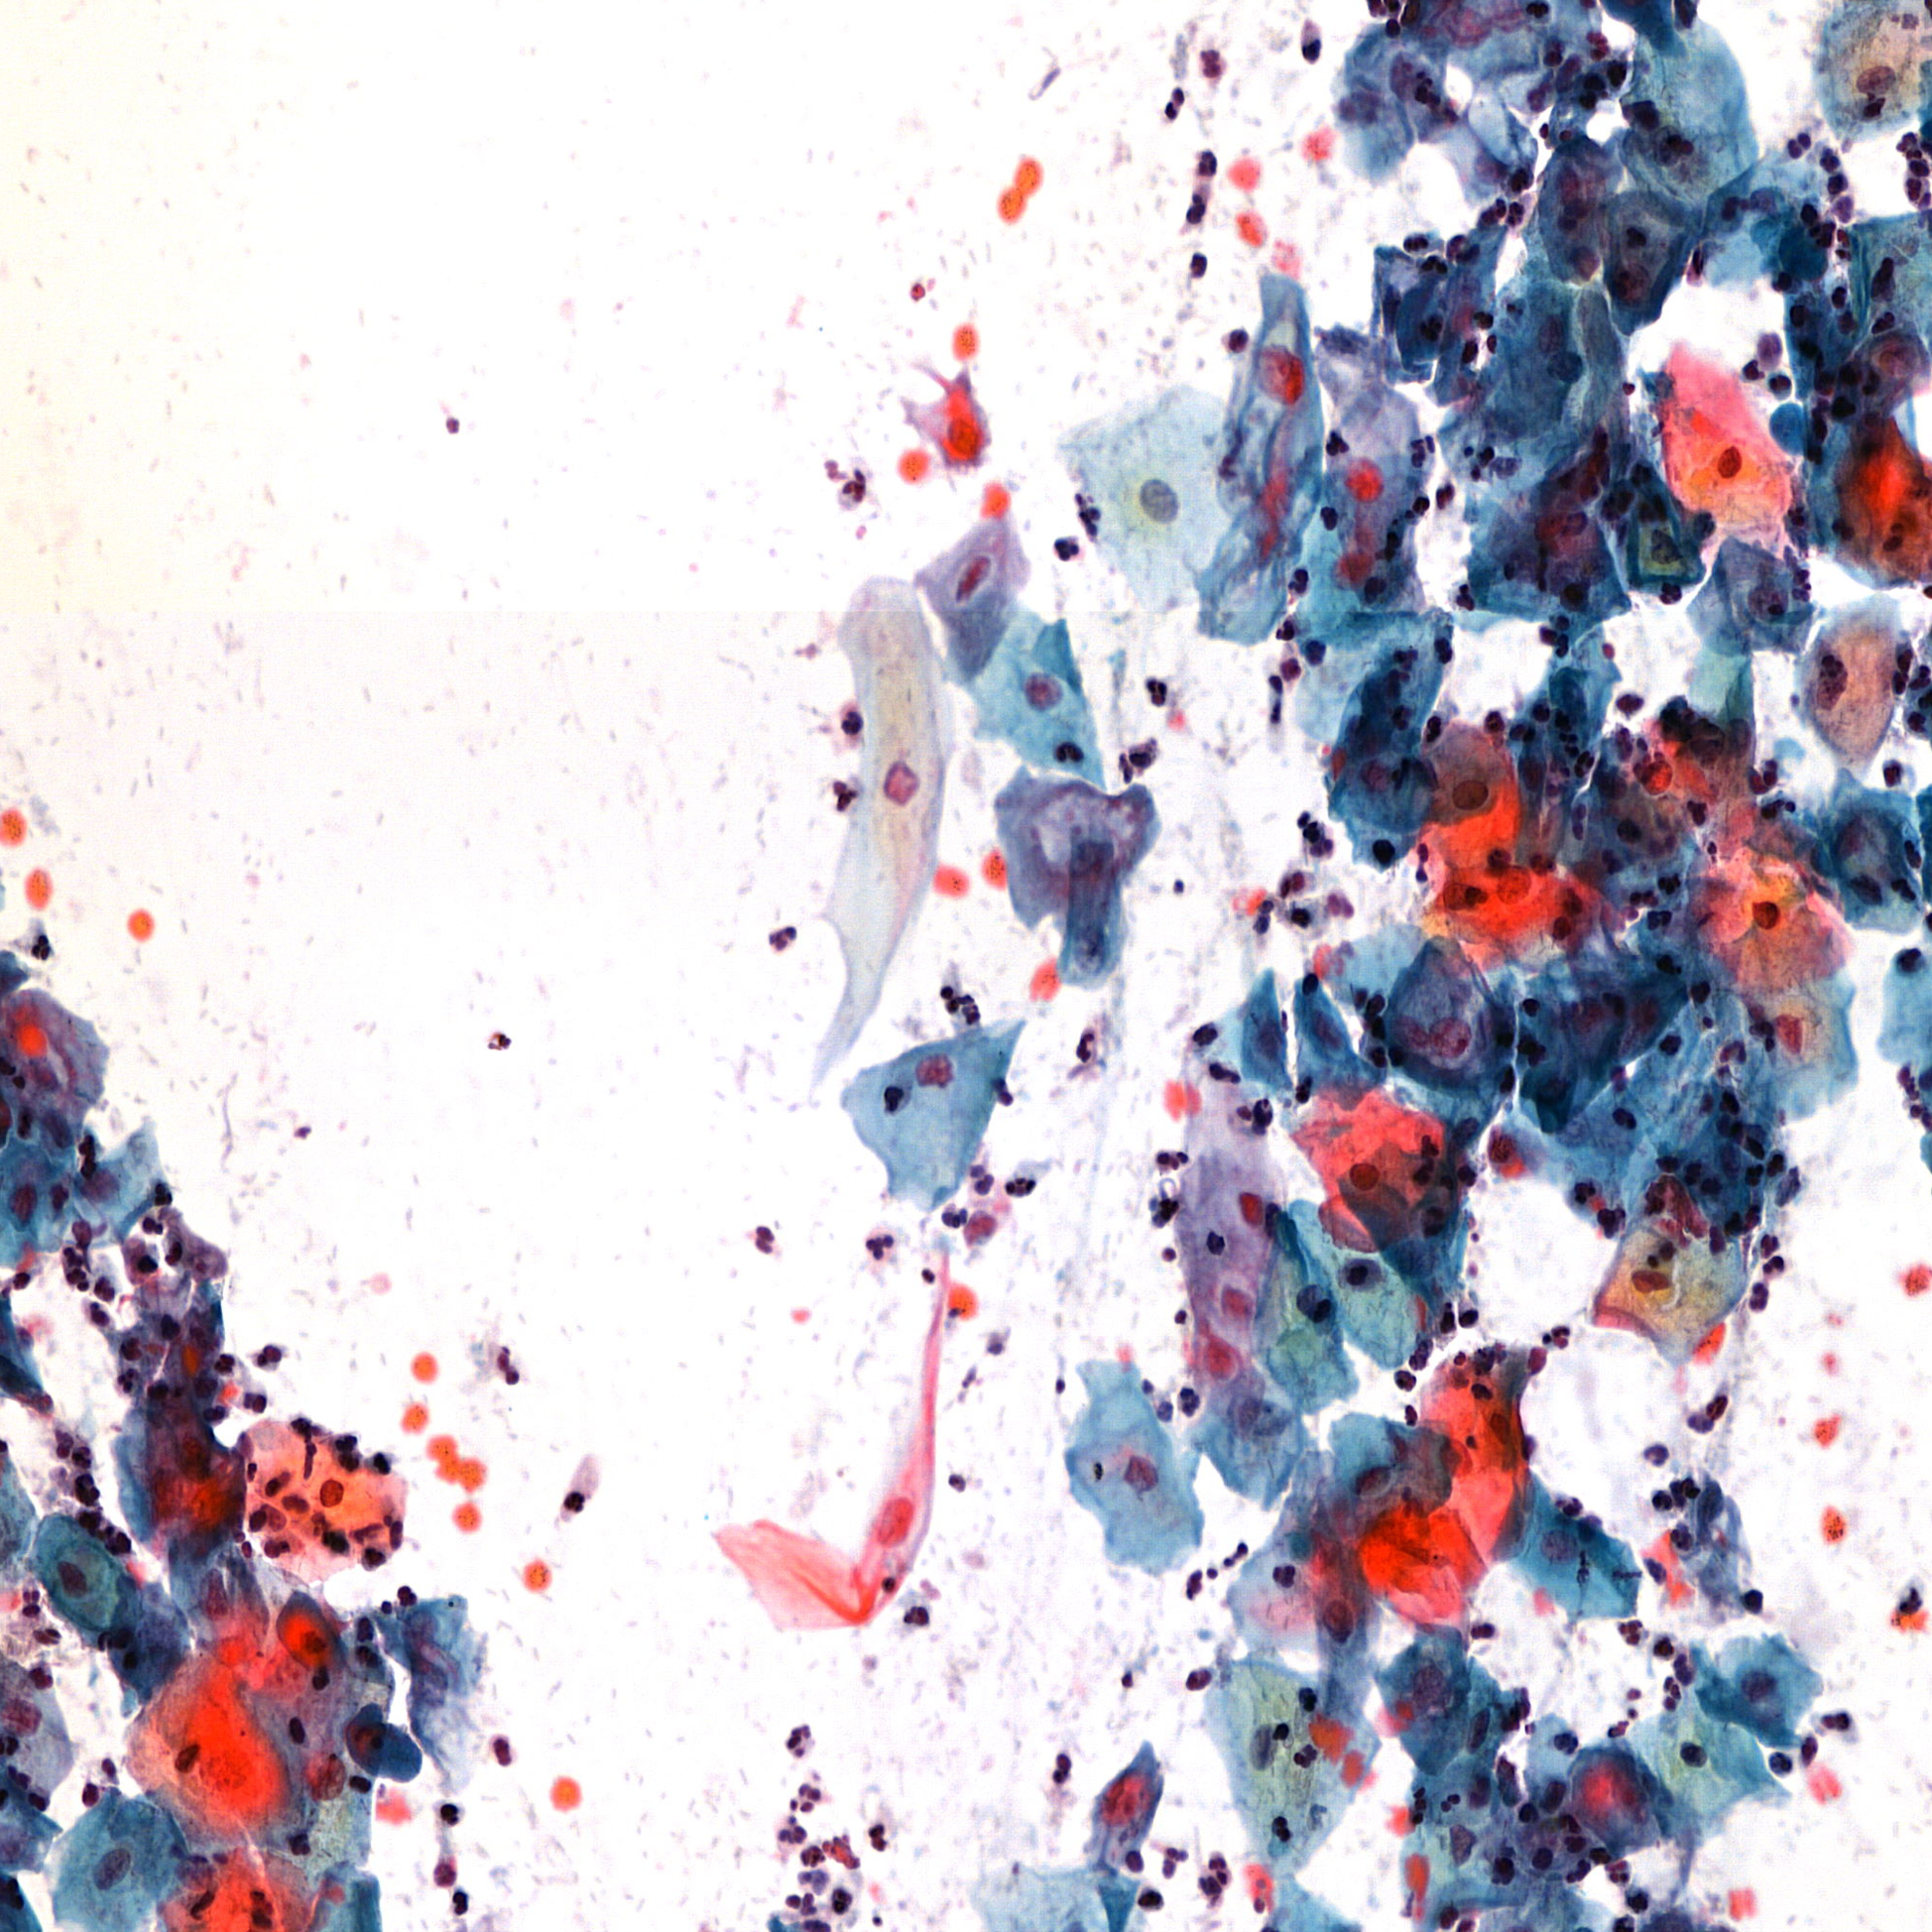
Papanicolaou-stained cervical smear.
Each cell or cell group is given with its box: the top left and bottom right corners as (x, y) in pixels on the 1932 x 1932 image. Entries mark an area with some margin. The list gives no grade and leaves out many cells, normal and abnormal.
No epithelial abnormality (NILM): (164, 1339), (492, 1651)
Not suitable for evaluation: (1798, 867), (1932, 1166)